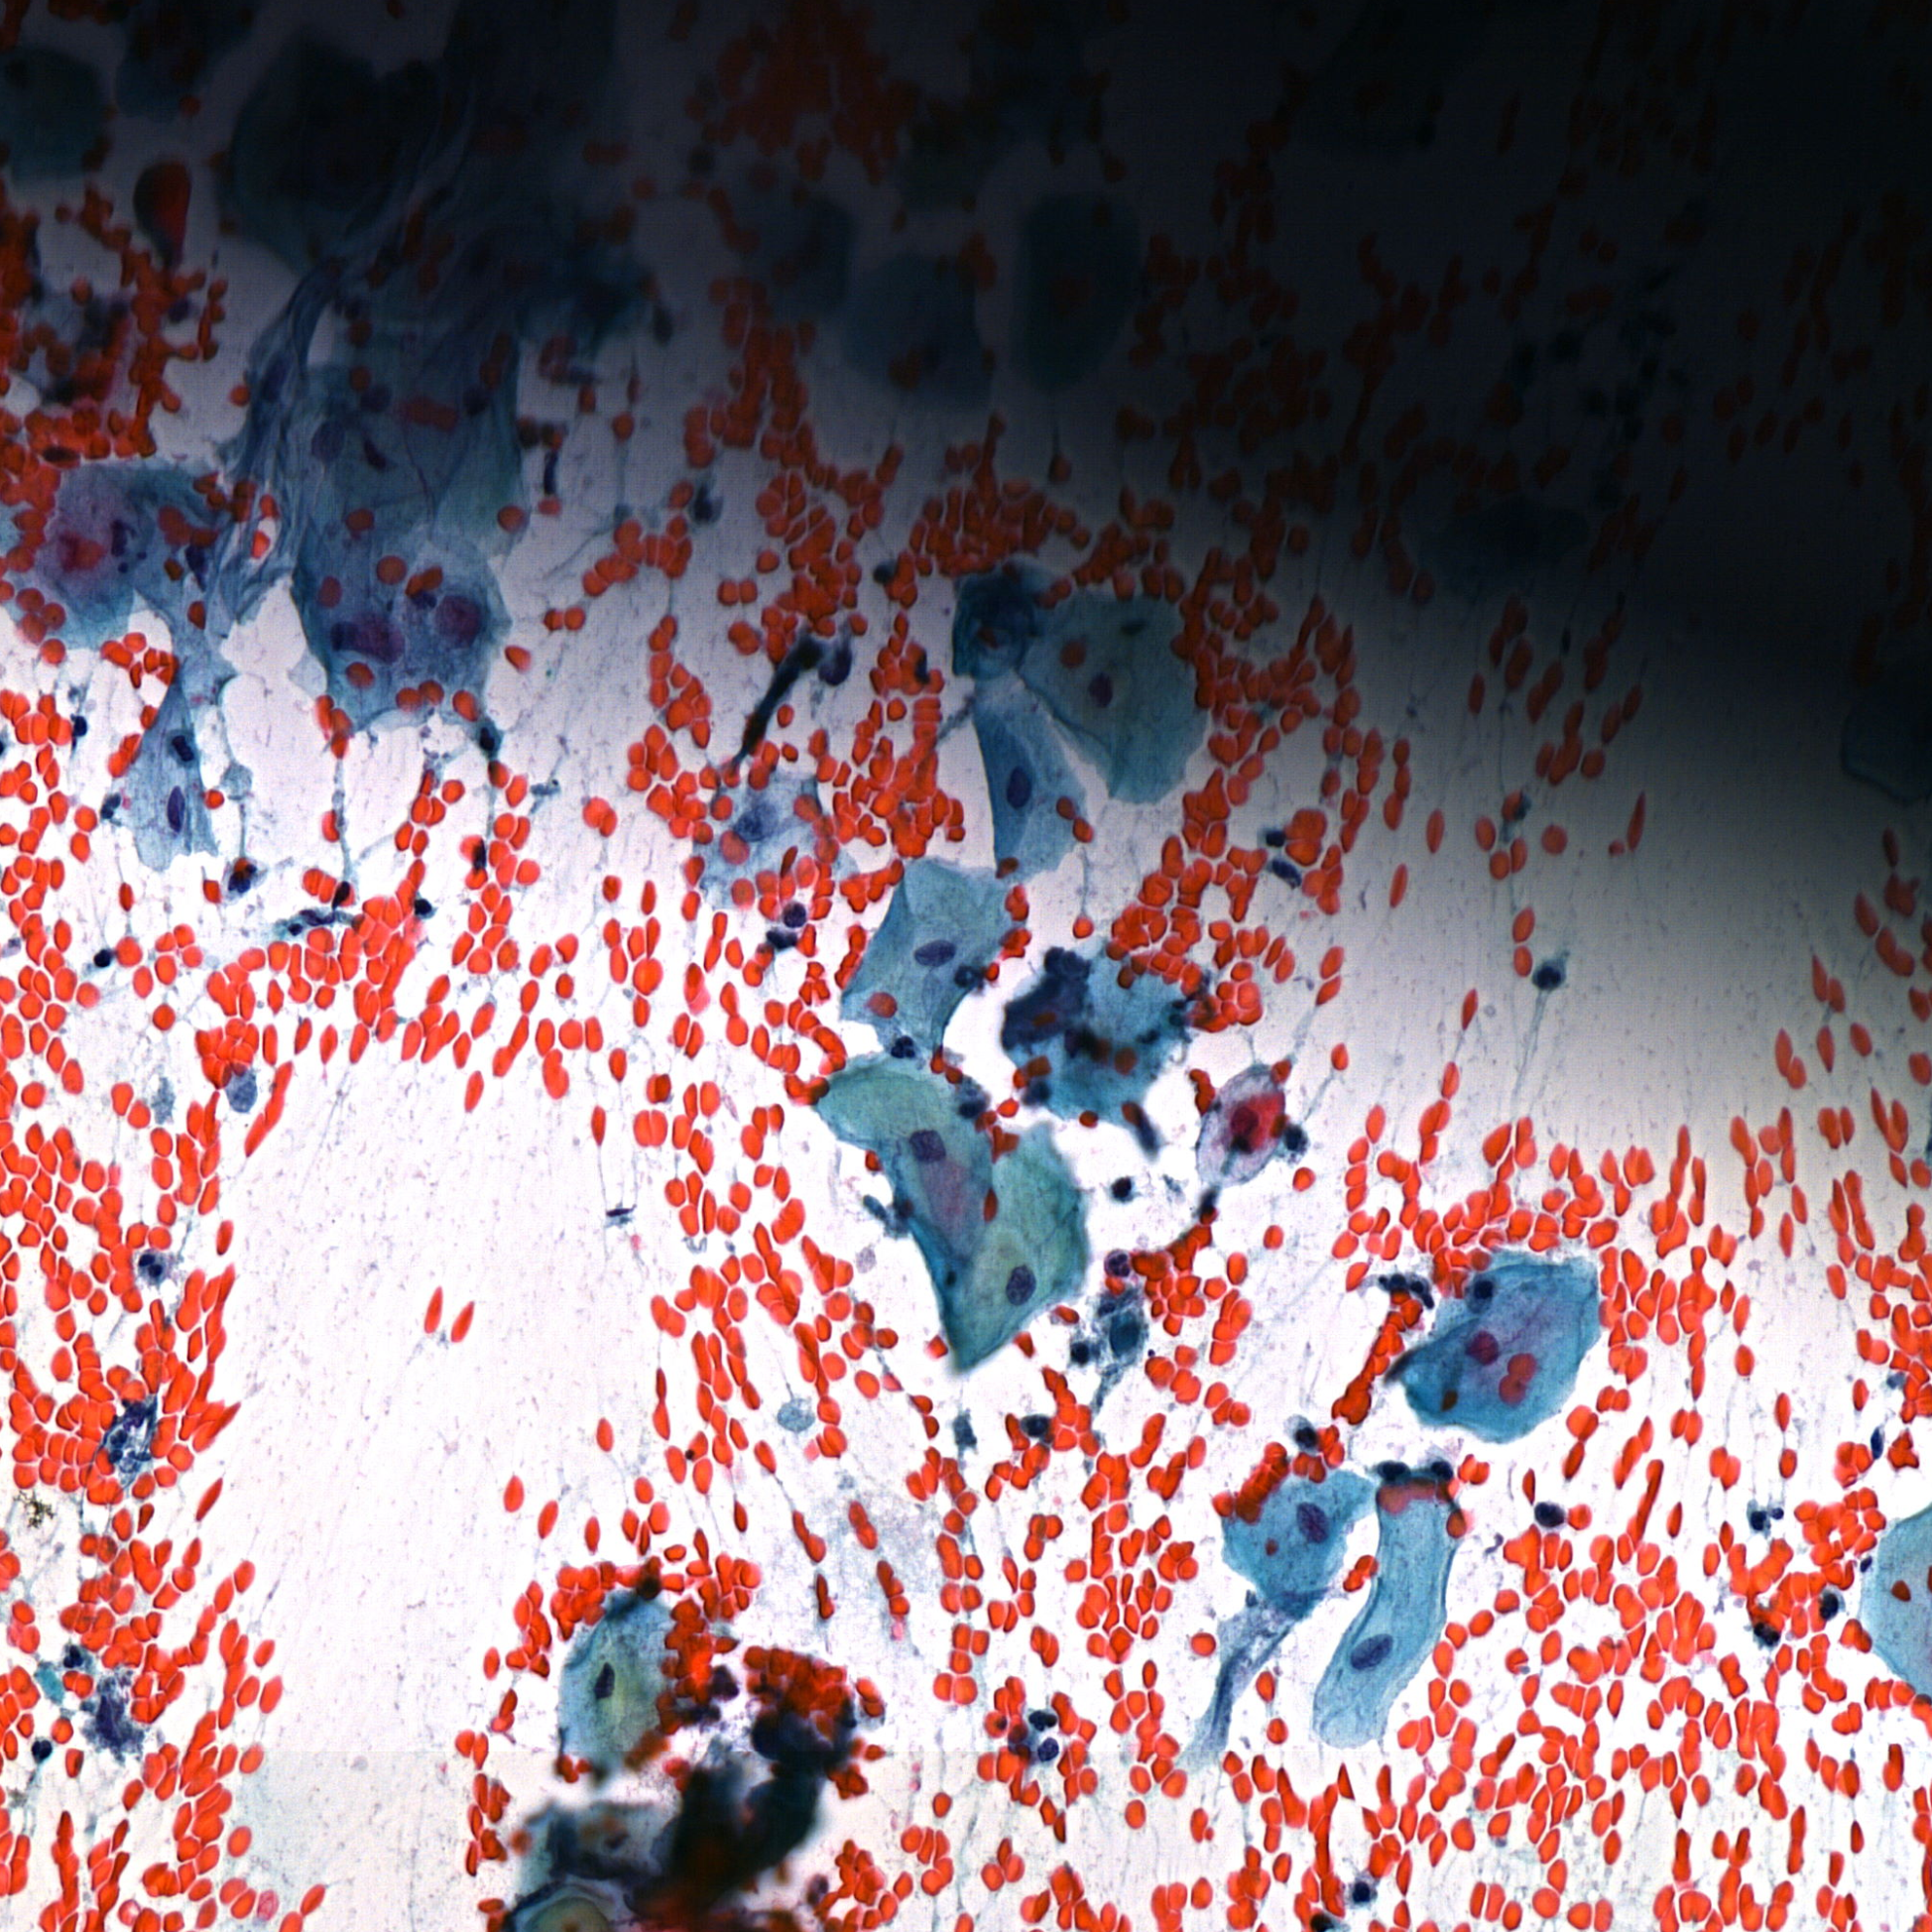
Papanicolaou-stained cervical smear.
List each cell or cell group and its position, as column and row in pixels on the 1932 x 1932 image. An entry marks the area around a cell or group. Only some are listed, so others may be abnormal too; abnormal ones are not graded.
1. Abnormal cells (epithelial cell abnormality): column 402, row 614
2. Normal, NILM: column 877, row 782
3. Normal, NILM: column 1506, row 1356
4. Abnormal cells (epithelial cell abnormality): column 1281, row 1578
5. Normal, NILM: column 1901, row 1598
6. Abnormal cells (epithelial cell abnormality): column 1383, row 1630
7. Normal, NILM: column 626, row 1689